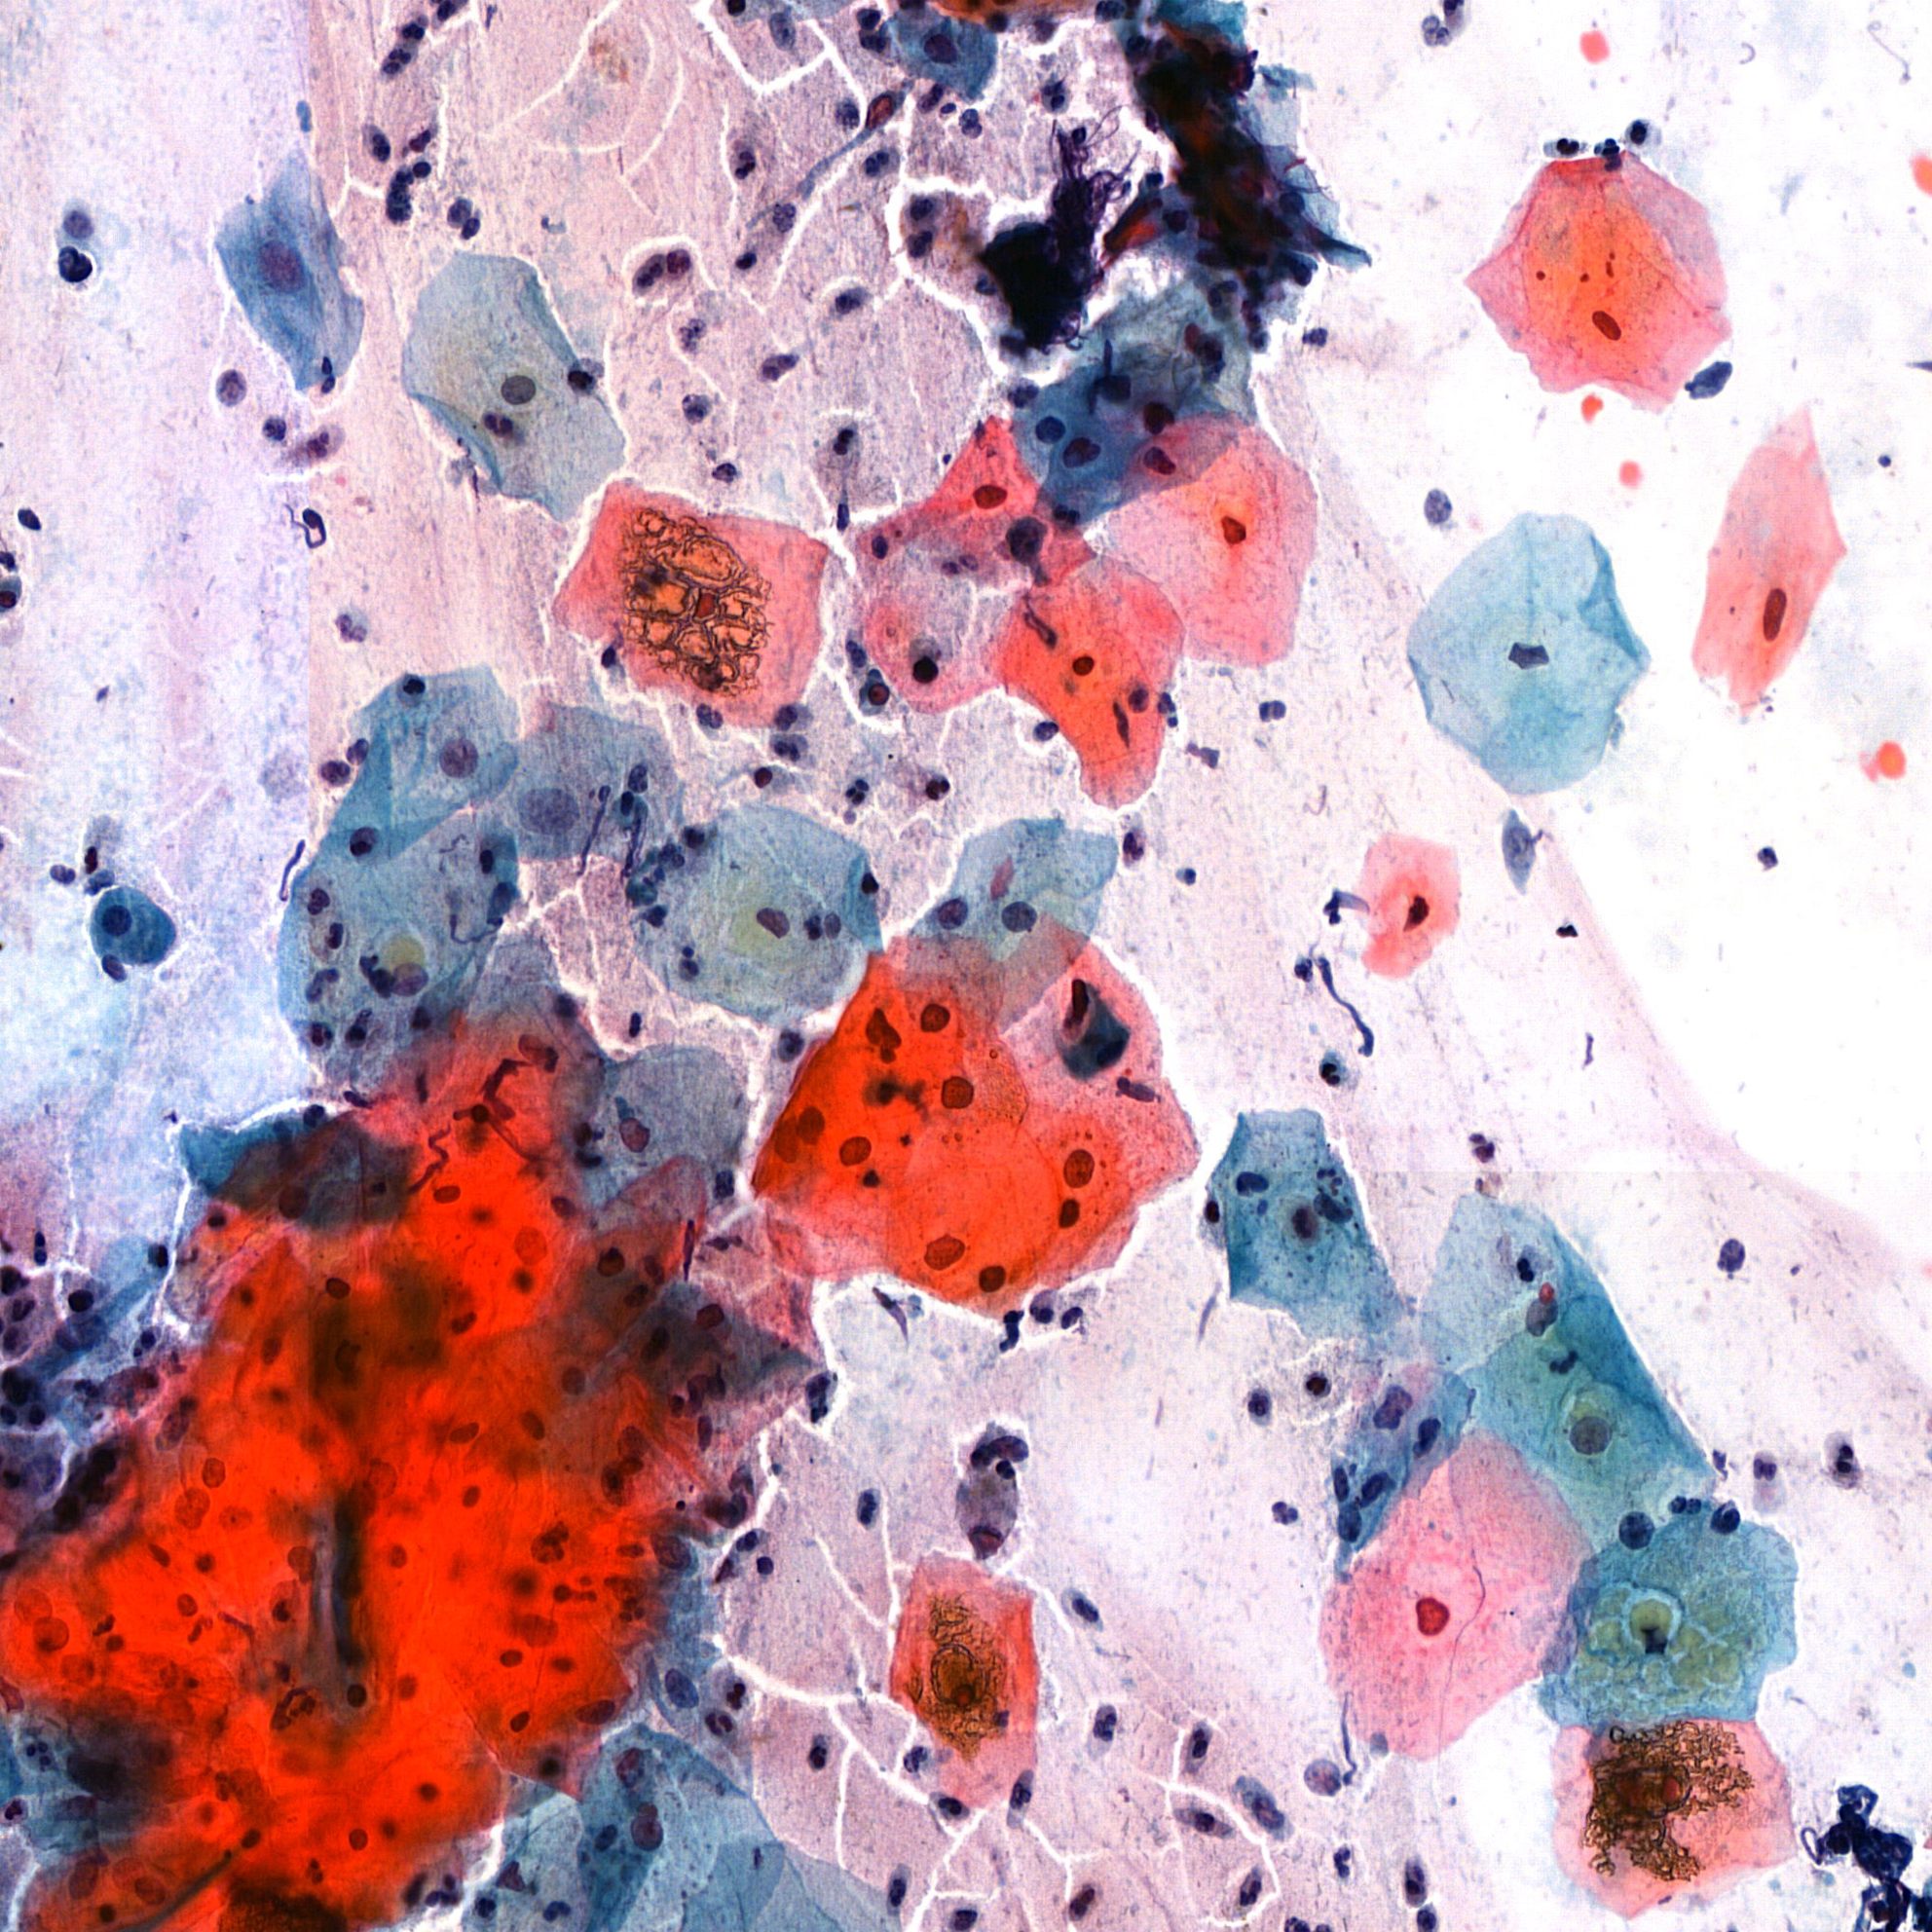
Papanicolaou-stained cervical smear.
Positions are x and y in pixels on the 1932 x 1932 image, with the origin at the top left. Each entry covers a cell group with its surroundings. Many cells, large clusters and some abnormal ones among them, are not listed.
Normal cells (NILM): x=1612, y=278; x=509, y=382; x=1783, y=545; x=919, y=613; x=1526, y=654; x=762, y=913; x=648, y=1151
Unsuitable for assessment: x=85, y=1785